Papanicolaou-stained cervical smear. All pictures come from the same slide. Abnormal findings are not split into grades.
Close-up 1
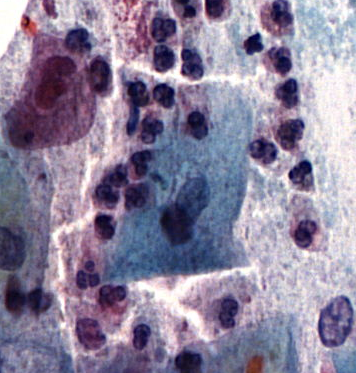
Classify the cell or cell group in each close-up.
Read as epithelial cell abnormality.
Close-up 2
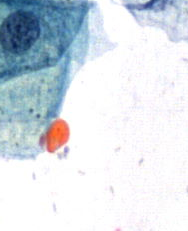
No epithelial abnormality (NILM).
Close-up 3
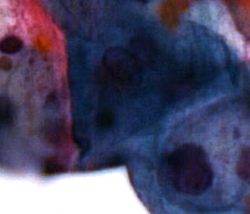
Classified as epithelial cell abnormality.
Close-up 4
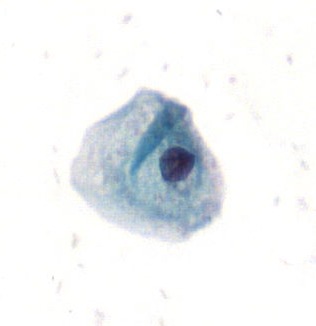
Epithelial cell abnormality.
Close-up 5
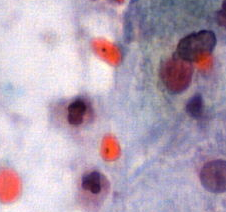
Interpretation: no epithelial abnormality (NILM).
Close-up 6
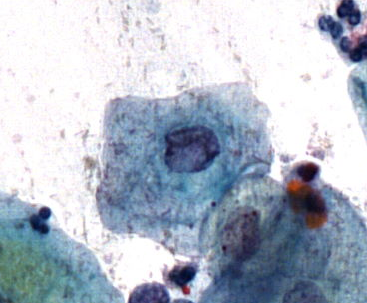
Epithelial cell abnormality.
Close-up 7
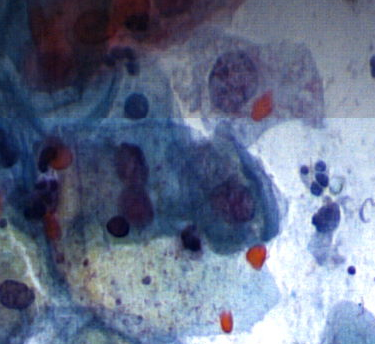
Read as epithelial cell abnormality.
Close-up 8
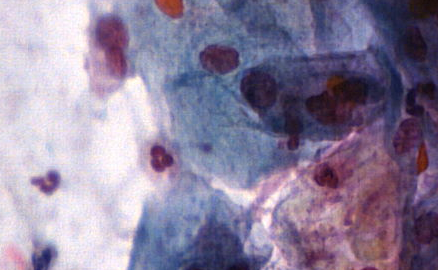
No epithelial abnormality (NILM).